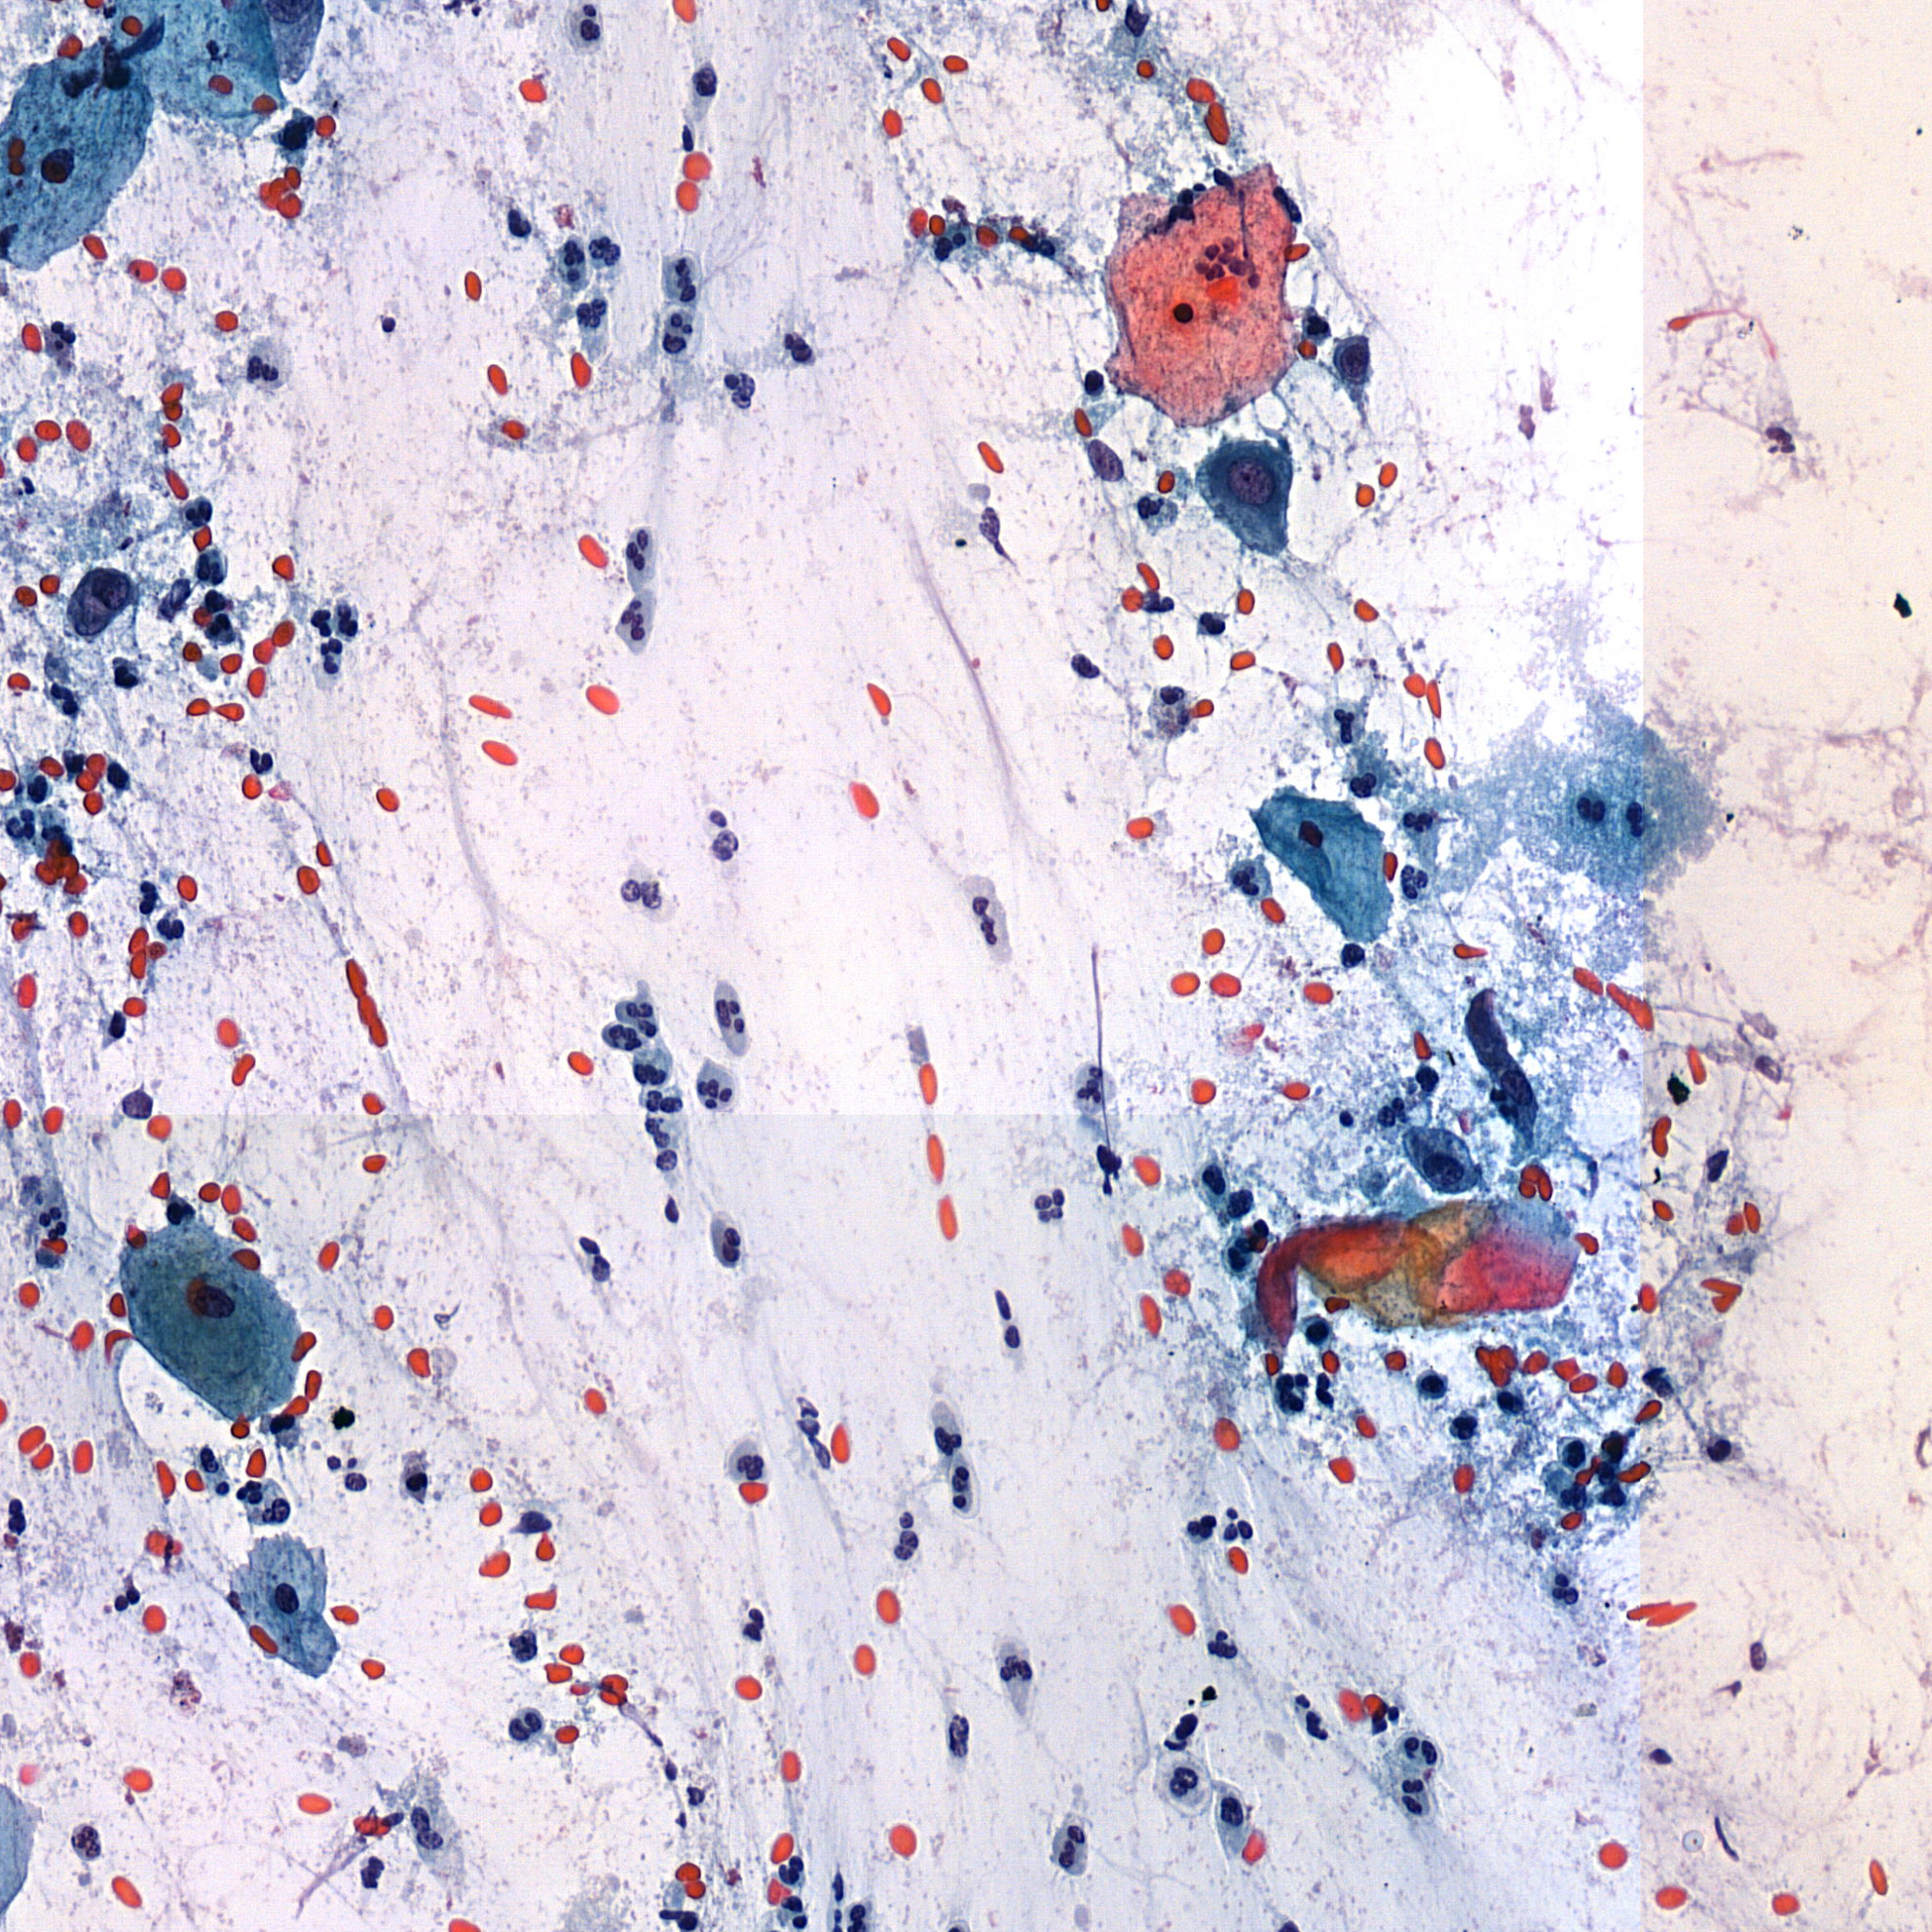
Conventional Pap smear, Papanicolaou stain, scanned with a 20x objective.
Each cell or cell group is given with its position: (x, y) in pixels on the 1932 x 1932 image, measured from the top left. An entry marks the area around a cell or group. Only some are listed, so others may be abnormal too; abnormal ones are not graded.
Normal, NILM: (1321, 862); (213, 1321); (281, 1607)
Not interpretable: (1463, 1283)